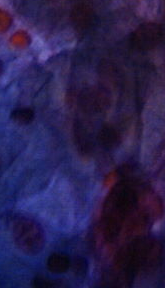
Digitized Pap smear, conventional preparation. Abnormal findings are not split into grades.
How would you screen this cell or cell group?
Normal cells (NILM).